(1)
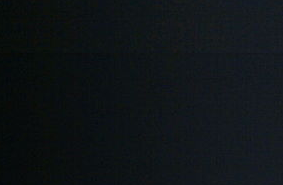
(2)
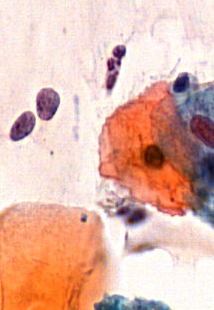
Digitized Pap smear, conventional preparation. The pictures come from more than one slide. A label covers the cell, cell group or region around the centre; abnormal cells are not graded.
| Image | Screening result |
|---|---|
| 1 | not interpretable |
| 2 | no epithelial abnormality (NILM) |